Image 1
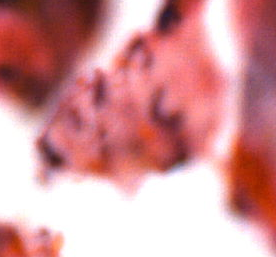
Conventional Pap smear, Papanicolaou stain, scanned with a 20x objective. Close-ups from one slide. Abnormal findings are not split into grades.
Not interpretable.
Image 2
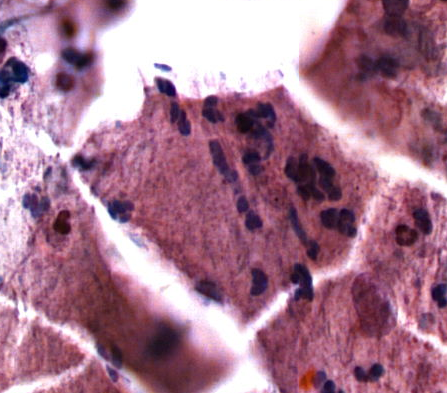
Classified as not interpretable.
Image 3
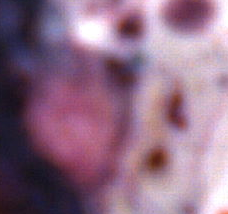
Read as not interpretable.
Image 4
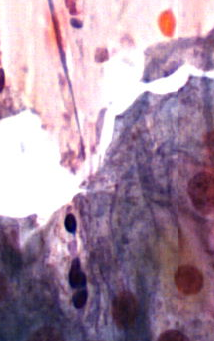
Interpretation: not interpretable.